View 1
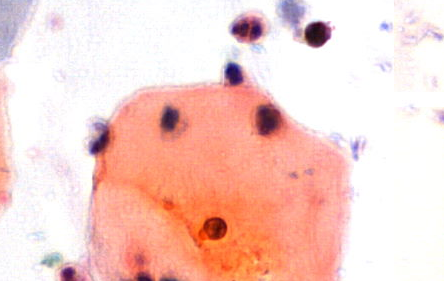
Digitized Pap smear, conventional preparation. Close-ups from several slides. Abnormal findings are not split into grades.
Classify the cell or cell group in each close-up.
Classified as negative for intraepithelial lesion or malignancy (NILM).
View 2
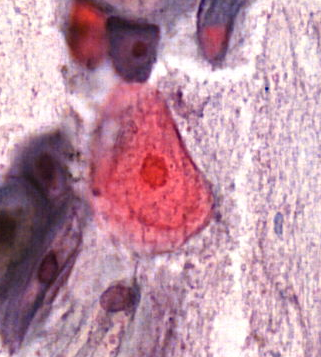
Negative for intraepithelial lesion or malignancy (NILM).
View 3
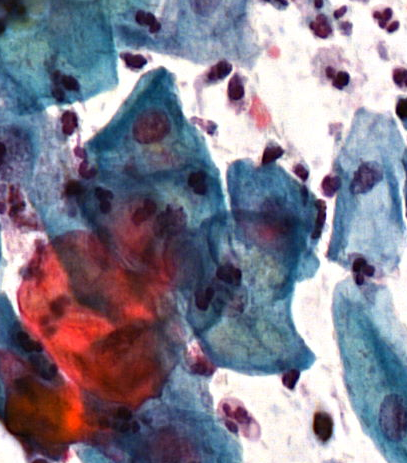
Read as negative for intraepithelial lesion or malignancy (NILM).
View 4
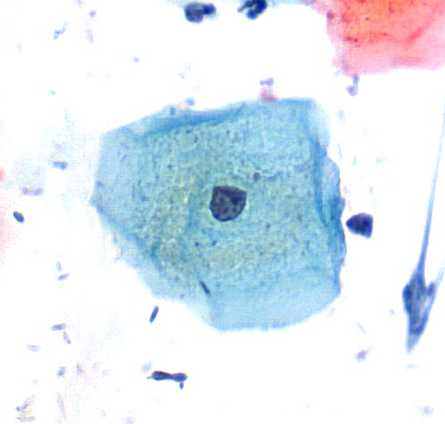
Seen here: negative for intraepithelial lesion or malignancy (NILM).
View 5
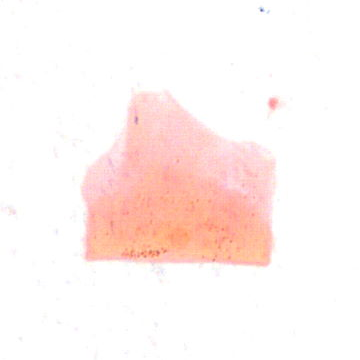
Classified as not suitable for evaluation.
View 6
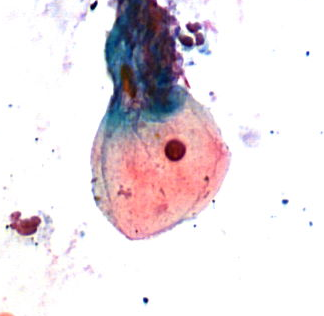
Seen here: negative for intraepithelial lesion or malignancy (NILM).
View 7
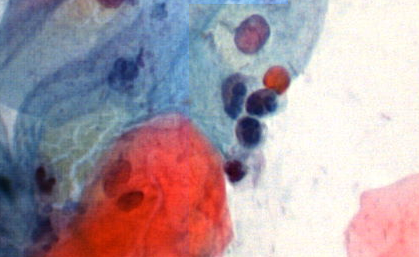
Not suitable for evaluation.
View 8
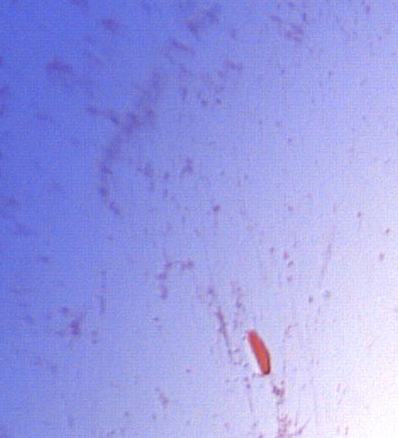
Classified as not suitable for evaluation.